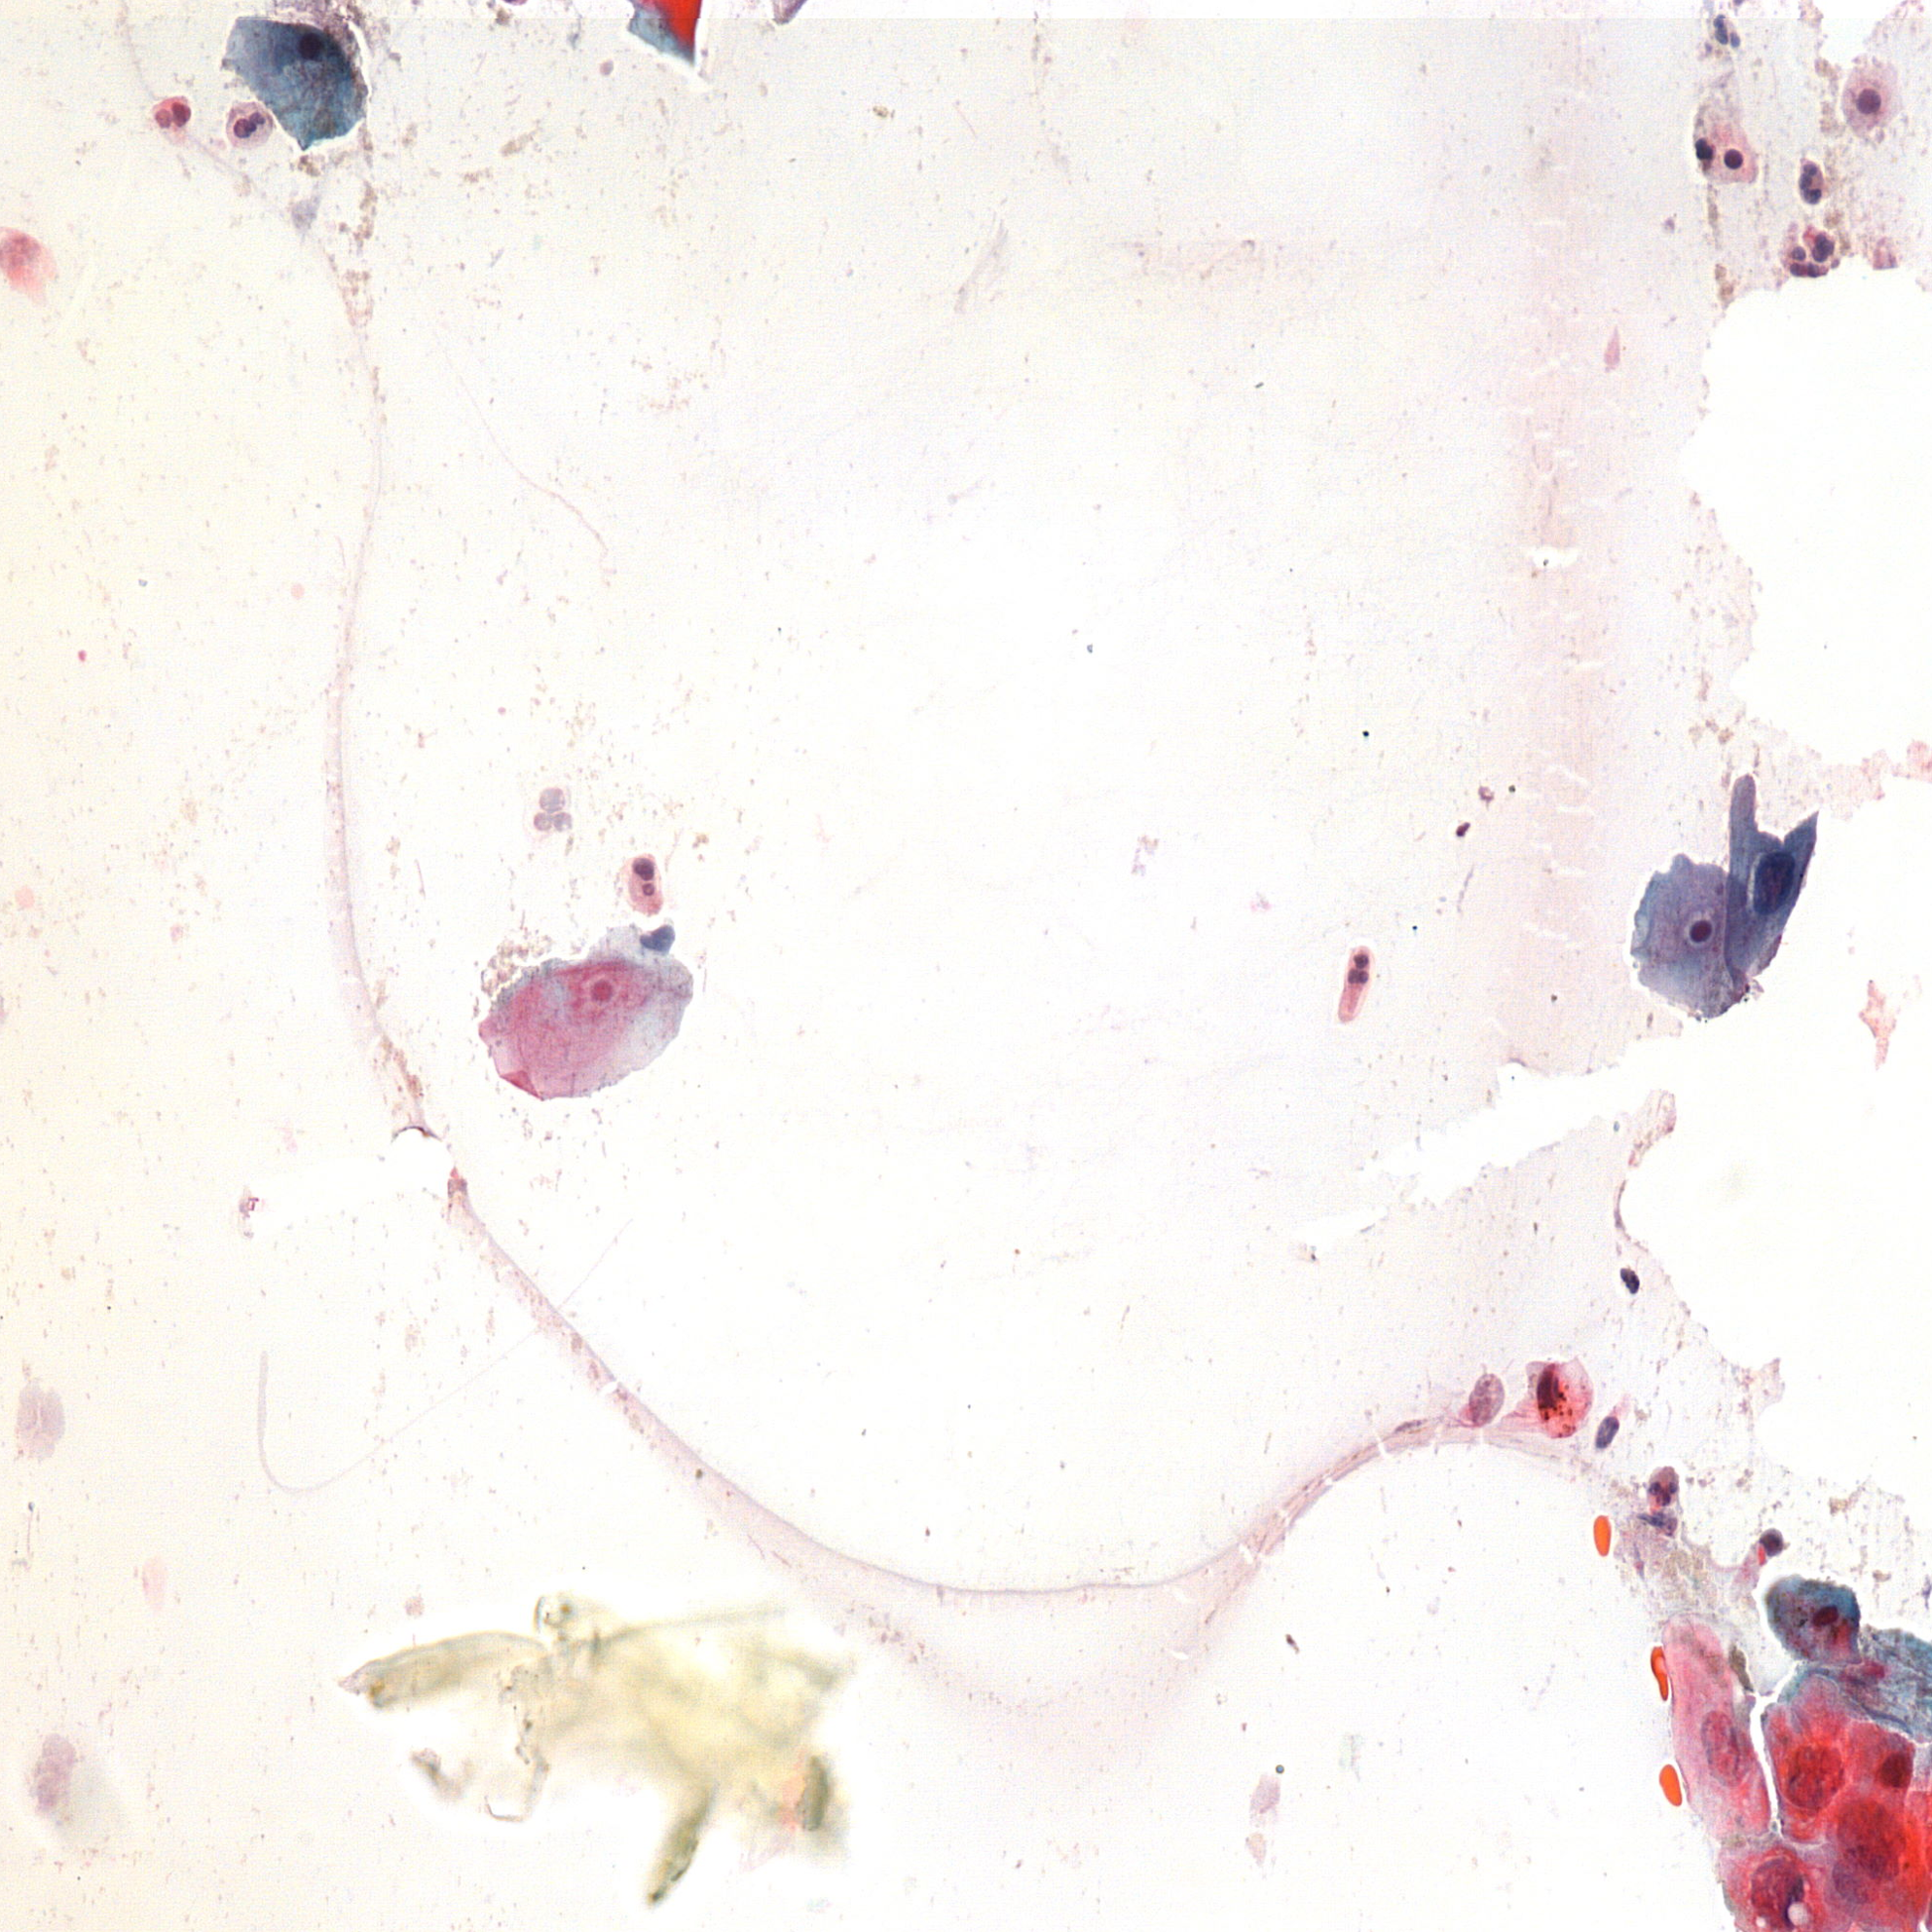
Conventional Pap smear, Papanicolaou stain, scanned with a 20x objective.
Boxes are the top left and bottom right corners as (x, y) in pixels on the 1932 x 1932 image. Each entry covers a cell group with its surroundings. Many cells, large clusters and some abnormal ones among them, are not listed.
Abnormal cells (epithelial cell abnormality): (1550, 749), (1887, 1101); (1571, 1552), (1931, 1932)
Normal, NILM: (145, 0), (451, 232)